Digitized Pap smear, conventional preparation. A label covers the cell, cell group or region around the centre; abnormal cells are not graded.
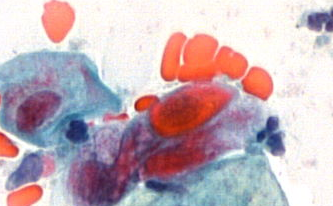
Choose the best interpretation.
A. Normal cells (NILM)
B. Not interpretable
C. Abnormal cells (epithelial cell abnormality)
C. Abnormal cells (epithelial cell abnormality)